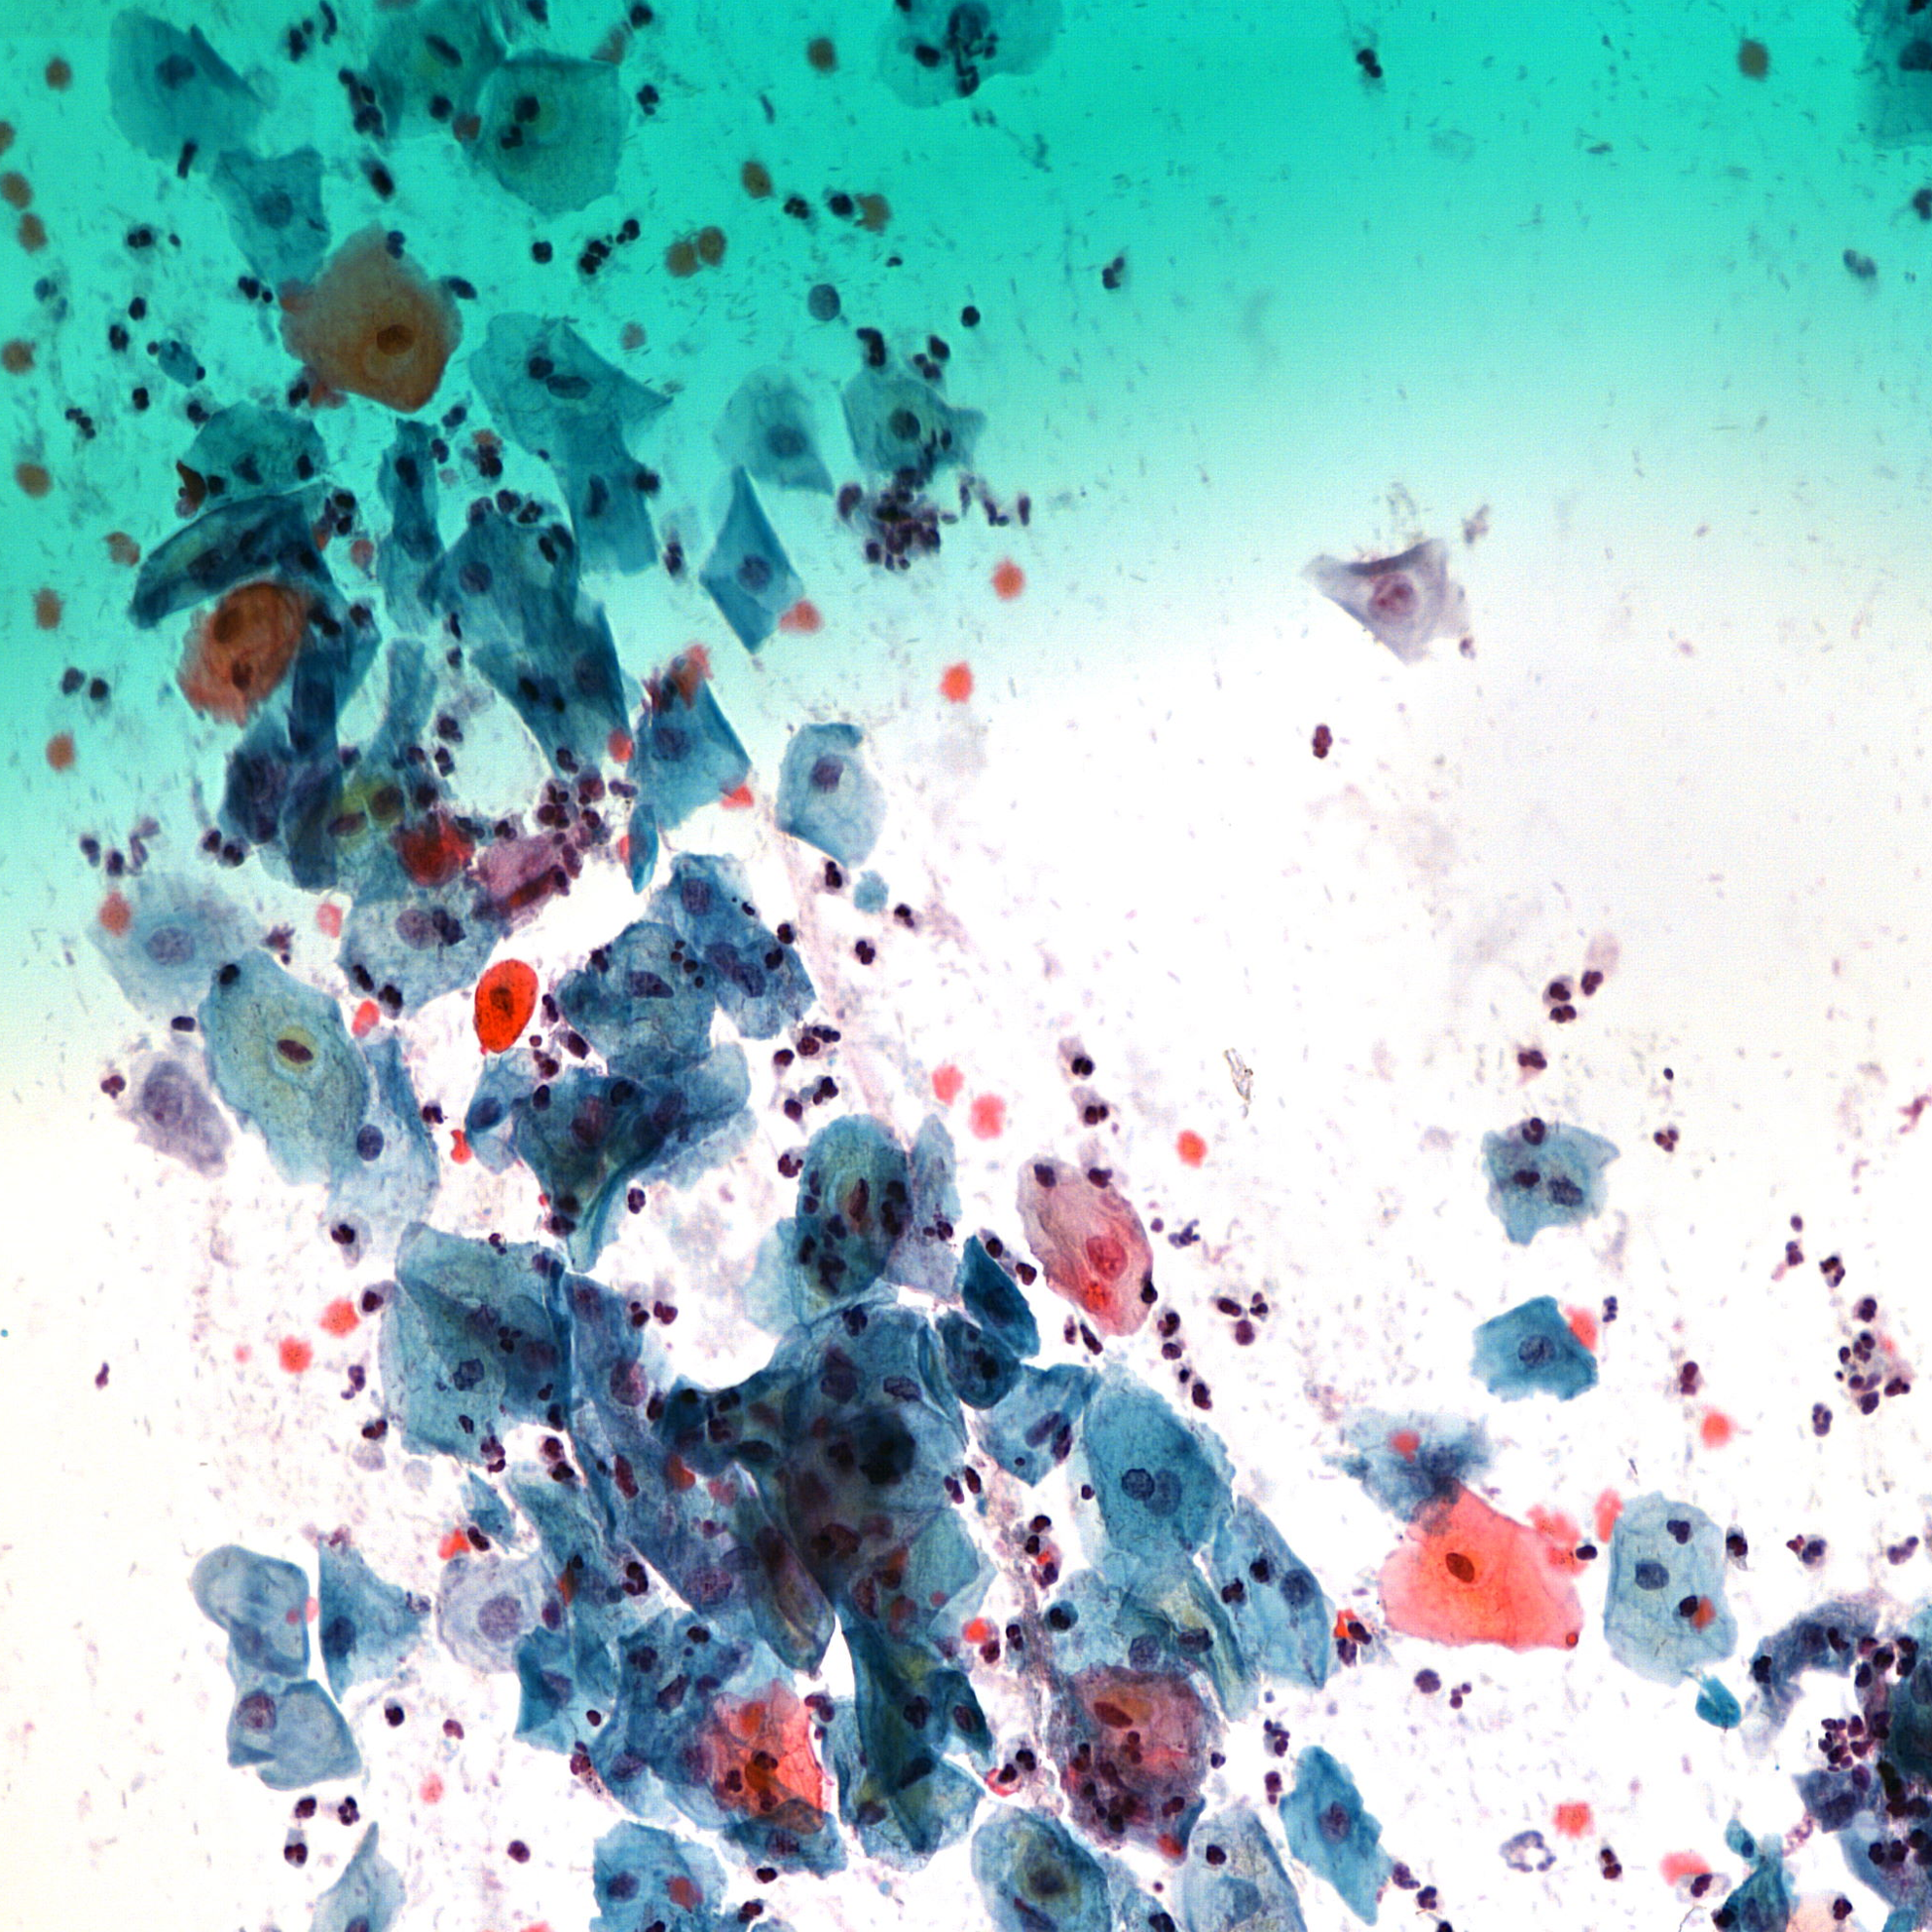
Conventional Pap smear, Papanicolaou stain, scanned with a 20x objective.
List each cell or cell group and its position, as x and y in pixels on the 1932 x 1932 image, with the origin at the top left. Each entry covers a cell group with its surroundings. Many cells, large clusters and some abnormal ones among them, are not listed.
- x=823, y=548: normal cells (NILM)
- x=676, y=757: normal cells (NILM)
- x=828, y=793: normal cells (NILM)
- x=403, y=889: normal cells (NILM)
- x=268, y=1052: normal cells (NILM)
- x=1547, y=1180: normal cells (NILM)
- x=1089, y=1248: abnormal epithelial cells
- x=513, y=1344: normal cells (NILM)
- x=1536, y=1351: normal cells (NILM)
- x=1420, y=1470: normal cells (NILM)
- x=1673, y=1586: normal cells (NILM)
- x=1341, y=1828: normal cells (NILM)
- x=1068, y=1877: normal cells (NILM)
- x=664, y=1883: normal cells (NILM)